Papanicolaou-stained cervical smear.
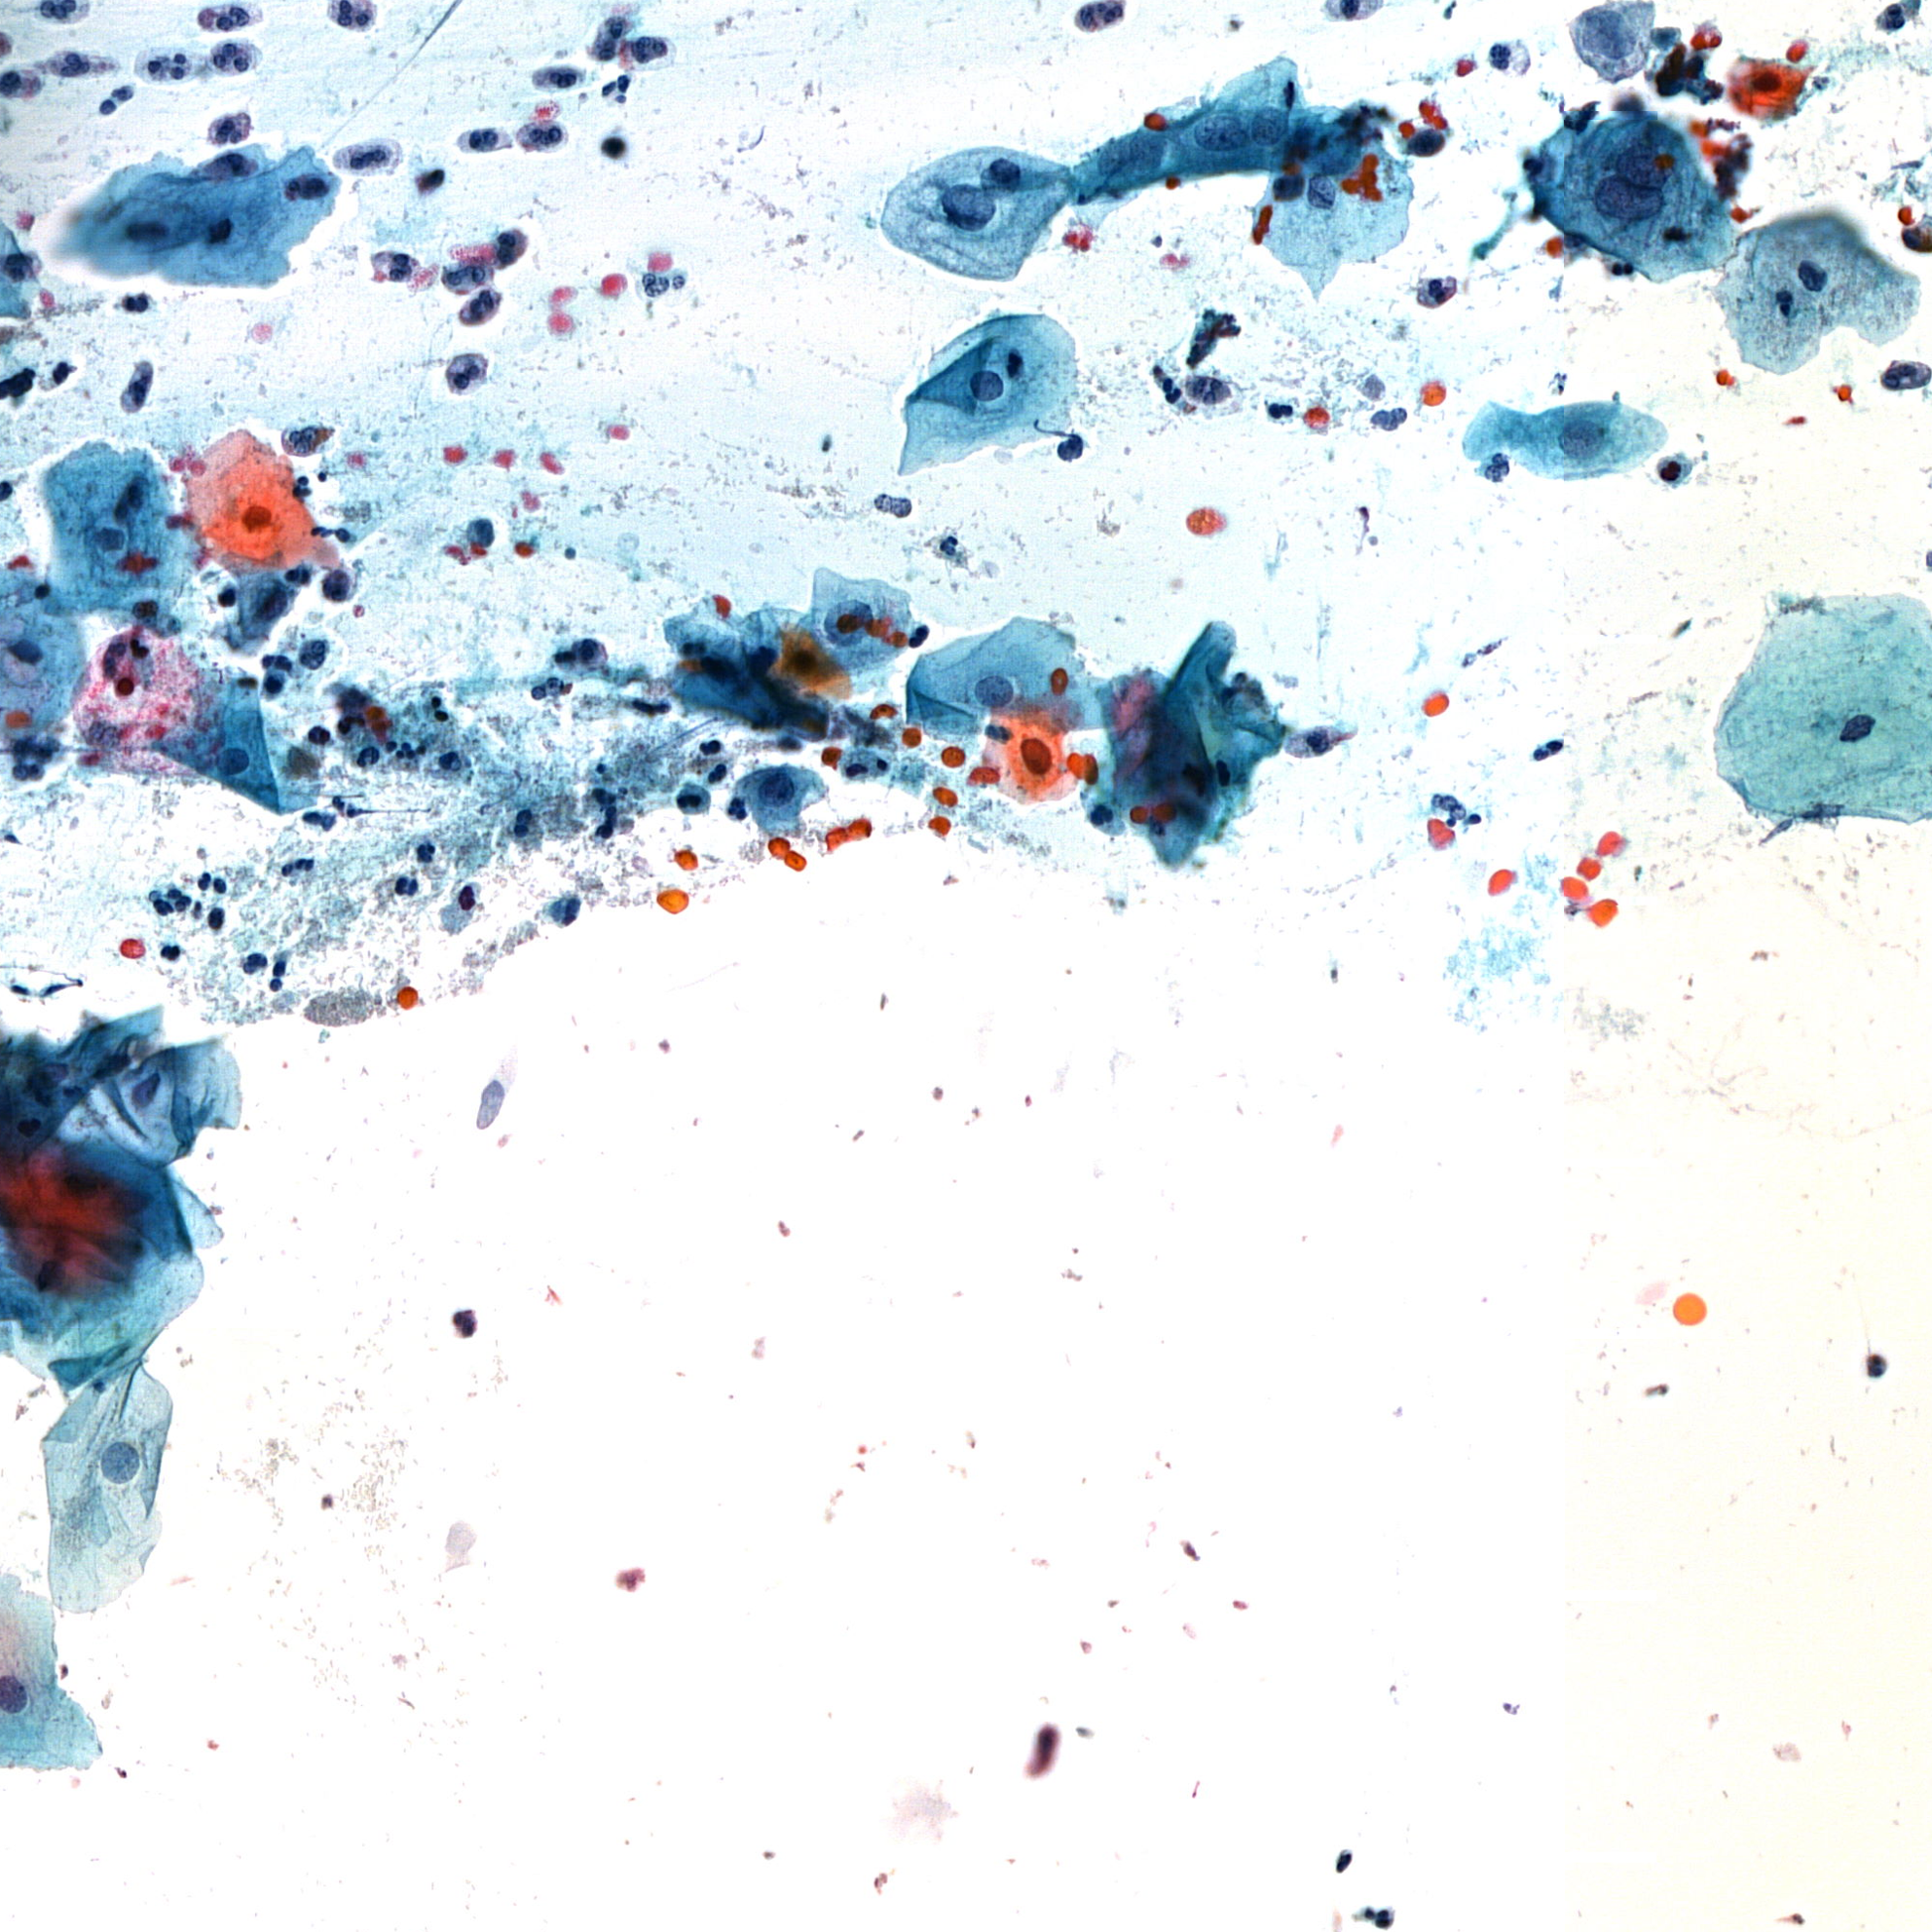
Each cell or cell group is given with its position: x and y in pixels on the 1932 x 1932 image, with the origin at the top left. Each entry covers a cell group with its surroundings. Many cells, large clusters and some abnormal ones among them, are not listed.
Abnormal epithelial cells: x=1625, y=39; x=966, y=212
Normal, NILM: x=211, y=219; x=990, y=384; x=1561, y=436; x=1785, y=716; x=244, y=751; x=776, y=799; x=47, y=1719